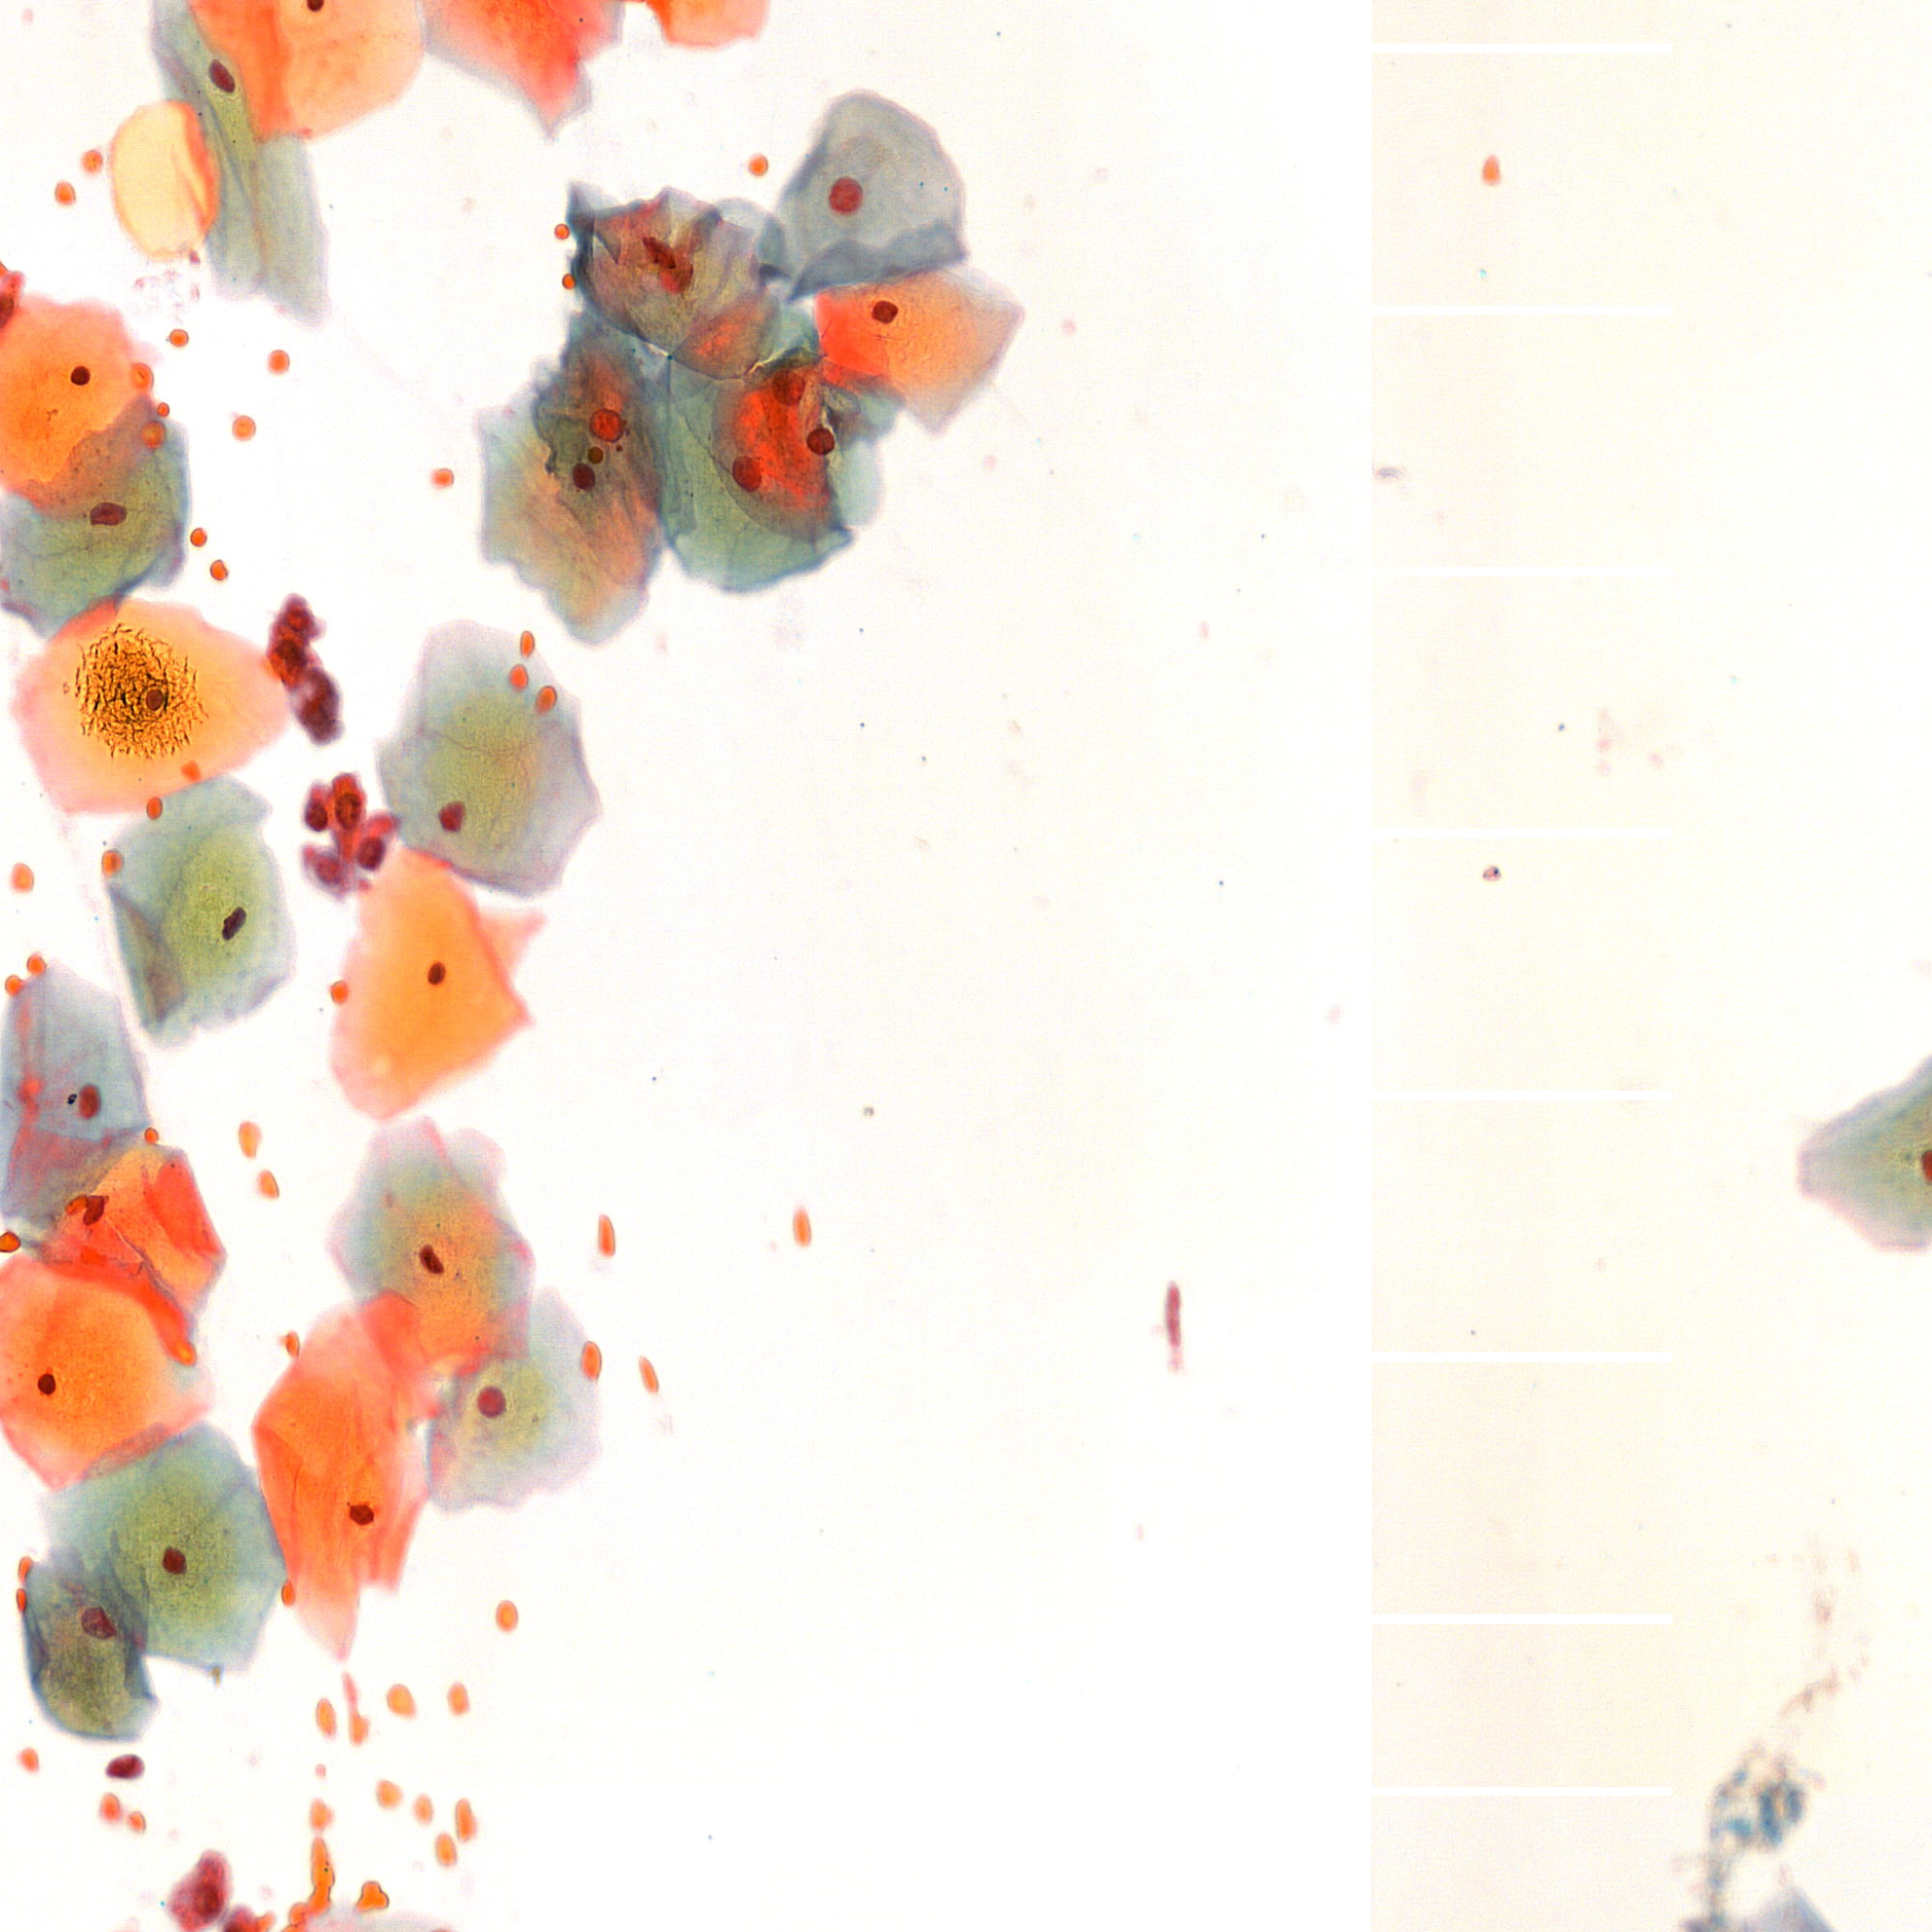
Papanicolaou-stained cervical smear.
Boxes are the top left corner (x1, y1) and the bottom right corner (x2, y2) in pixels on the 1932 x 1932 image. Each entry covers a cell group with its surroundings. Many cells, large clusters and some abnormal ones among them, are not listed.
Normal, NILM: x1=0, y1=192, x2=265, y2=601; x1=159, y1=1259, x2=517, y2=1707; x1=53, y1=1399, x2=296, y2=1651